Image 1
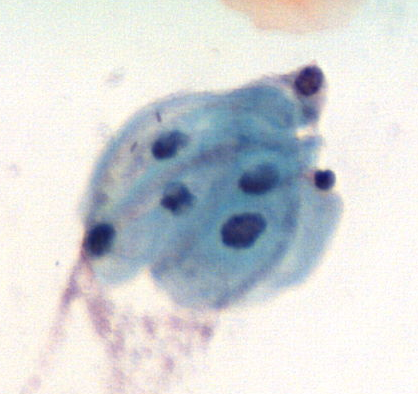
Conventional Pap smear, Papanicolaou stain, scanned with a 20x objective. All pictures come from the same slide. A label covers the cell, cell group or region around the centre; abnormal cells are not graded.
Interpretation: abnormal epithelial cells.
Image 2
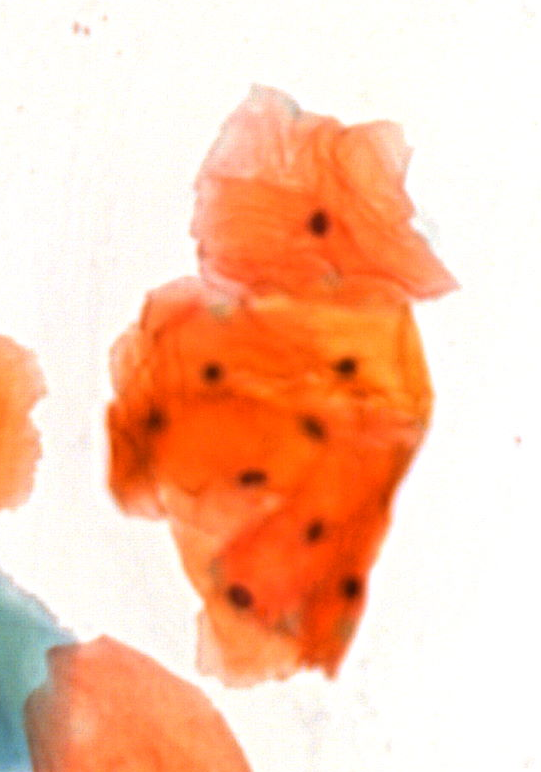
Interpretation: normal, NILM.
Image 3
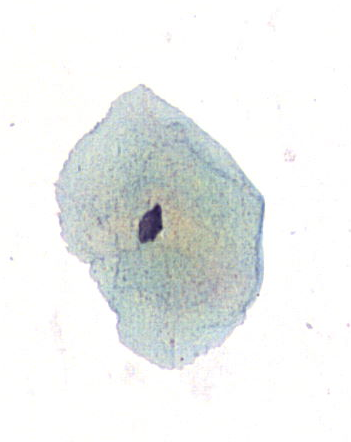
Interpretation: normal, NILM.
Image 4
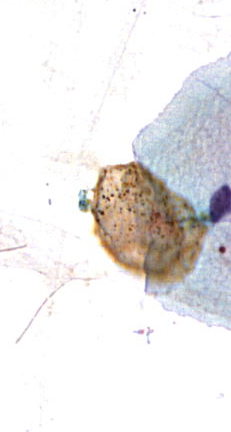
Classified as normal, NILM.
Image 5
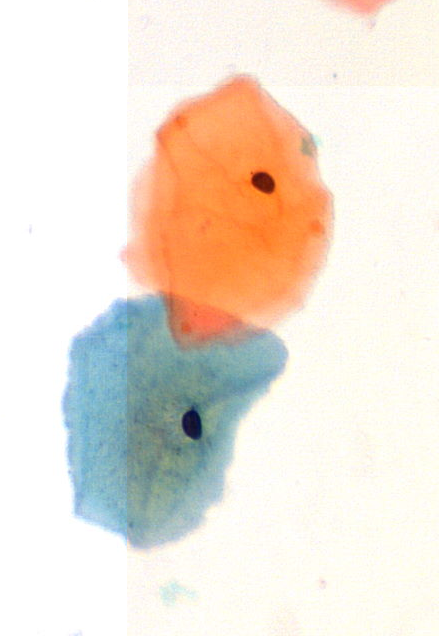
Classified as normal, NILM.
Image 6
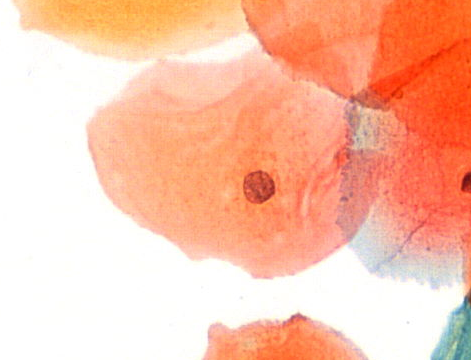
Interpretation: normal, NILM.
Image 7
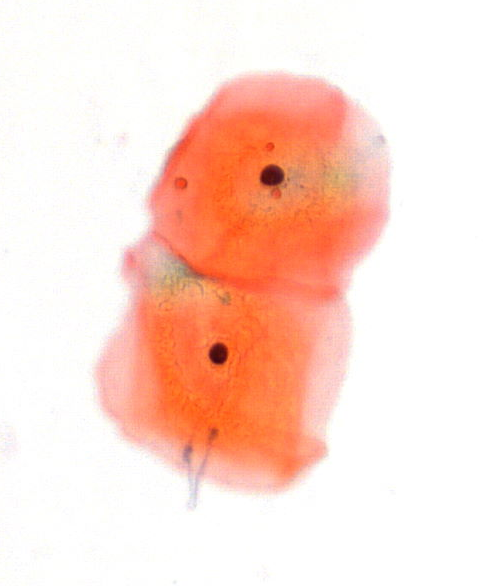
Interpretation: normal, NILM.
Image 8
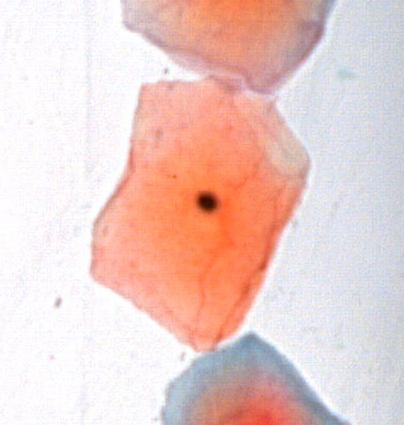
Read as normal, NILM.